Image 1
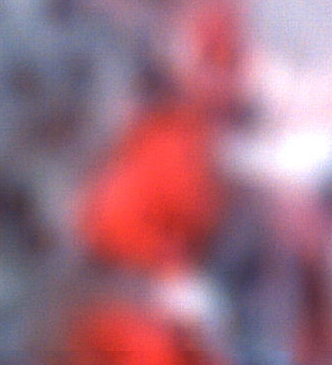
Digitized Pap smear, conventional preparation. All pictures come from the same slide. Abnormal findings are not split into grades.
Interpretation: not interpretable.
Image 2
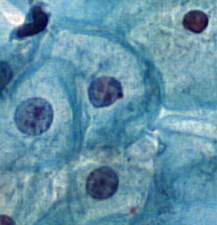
Seen here: no epithelial abnormality (NILM).